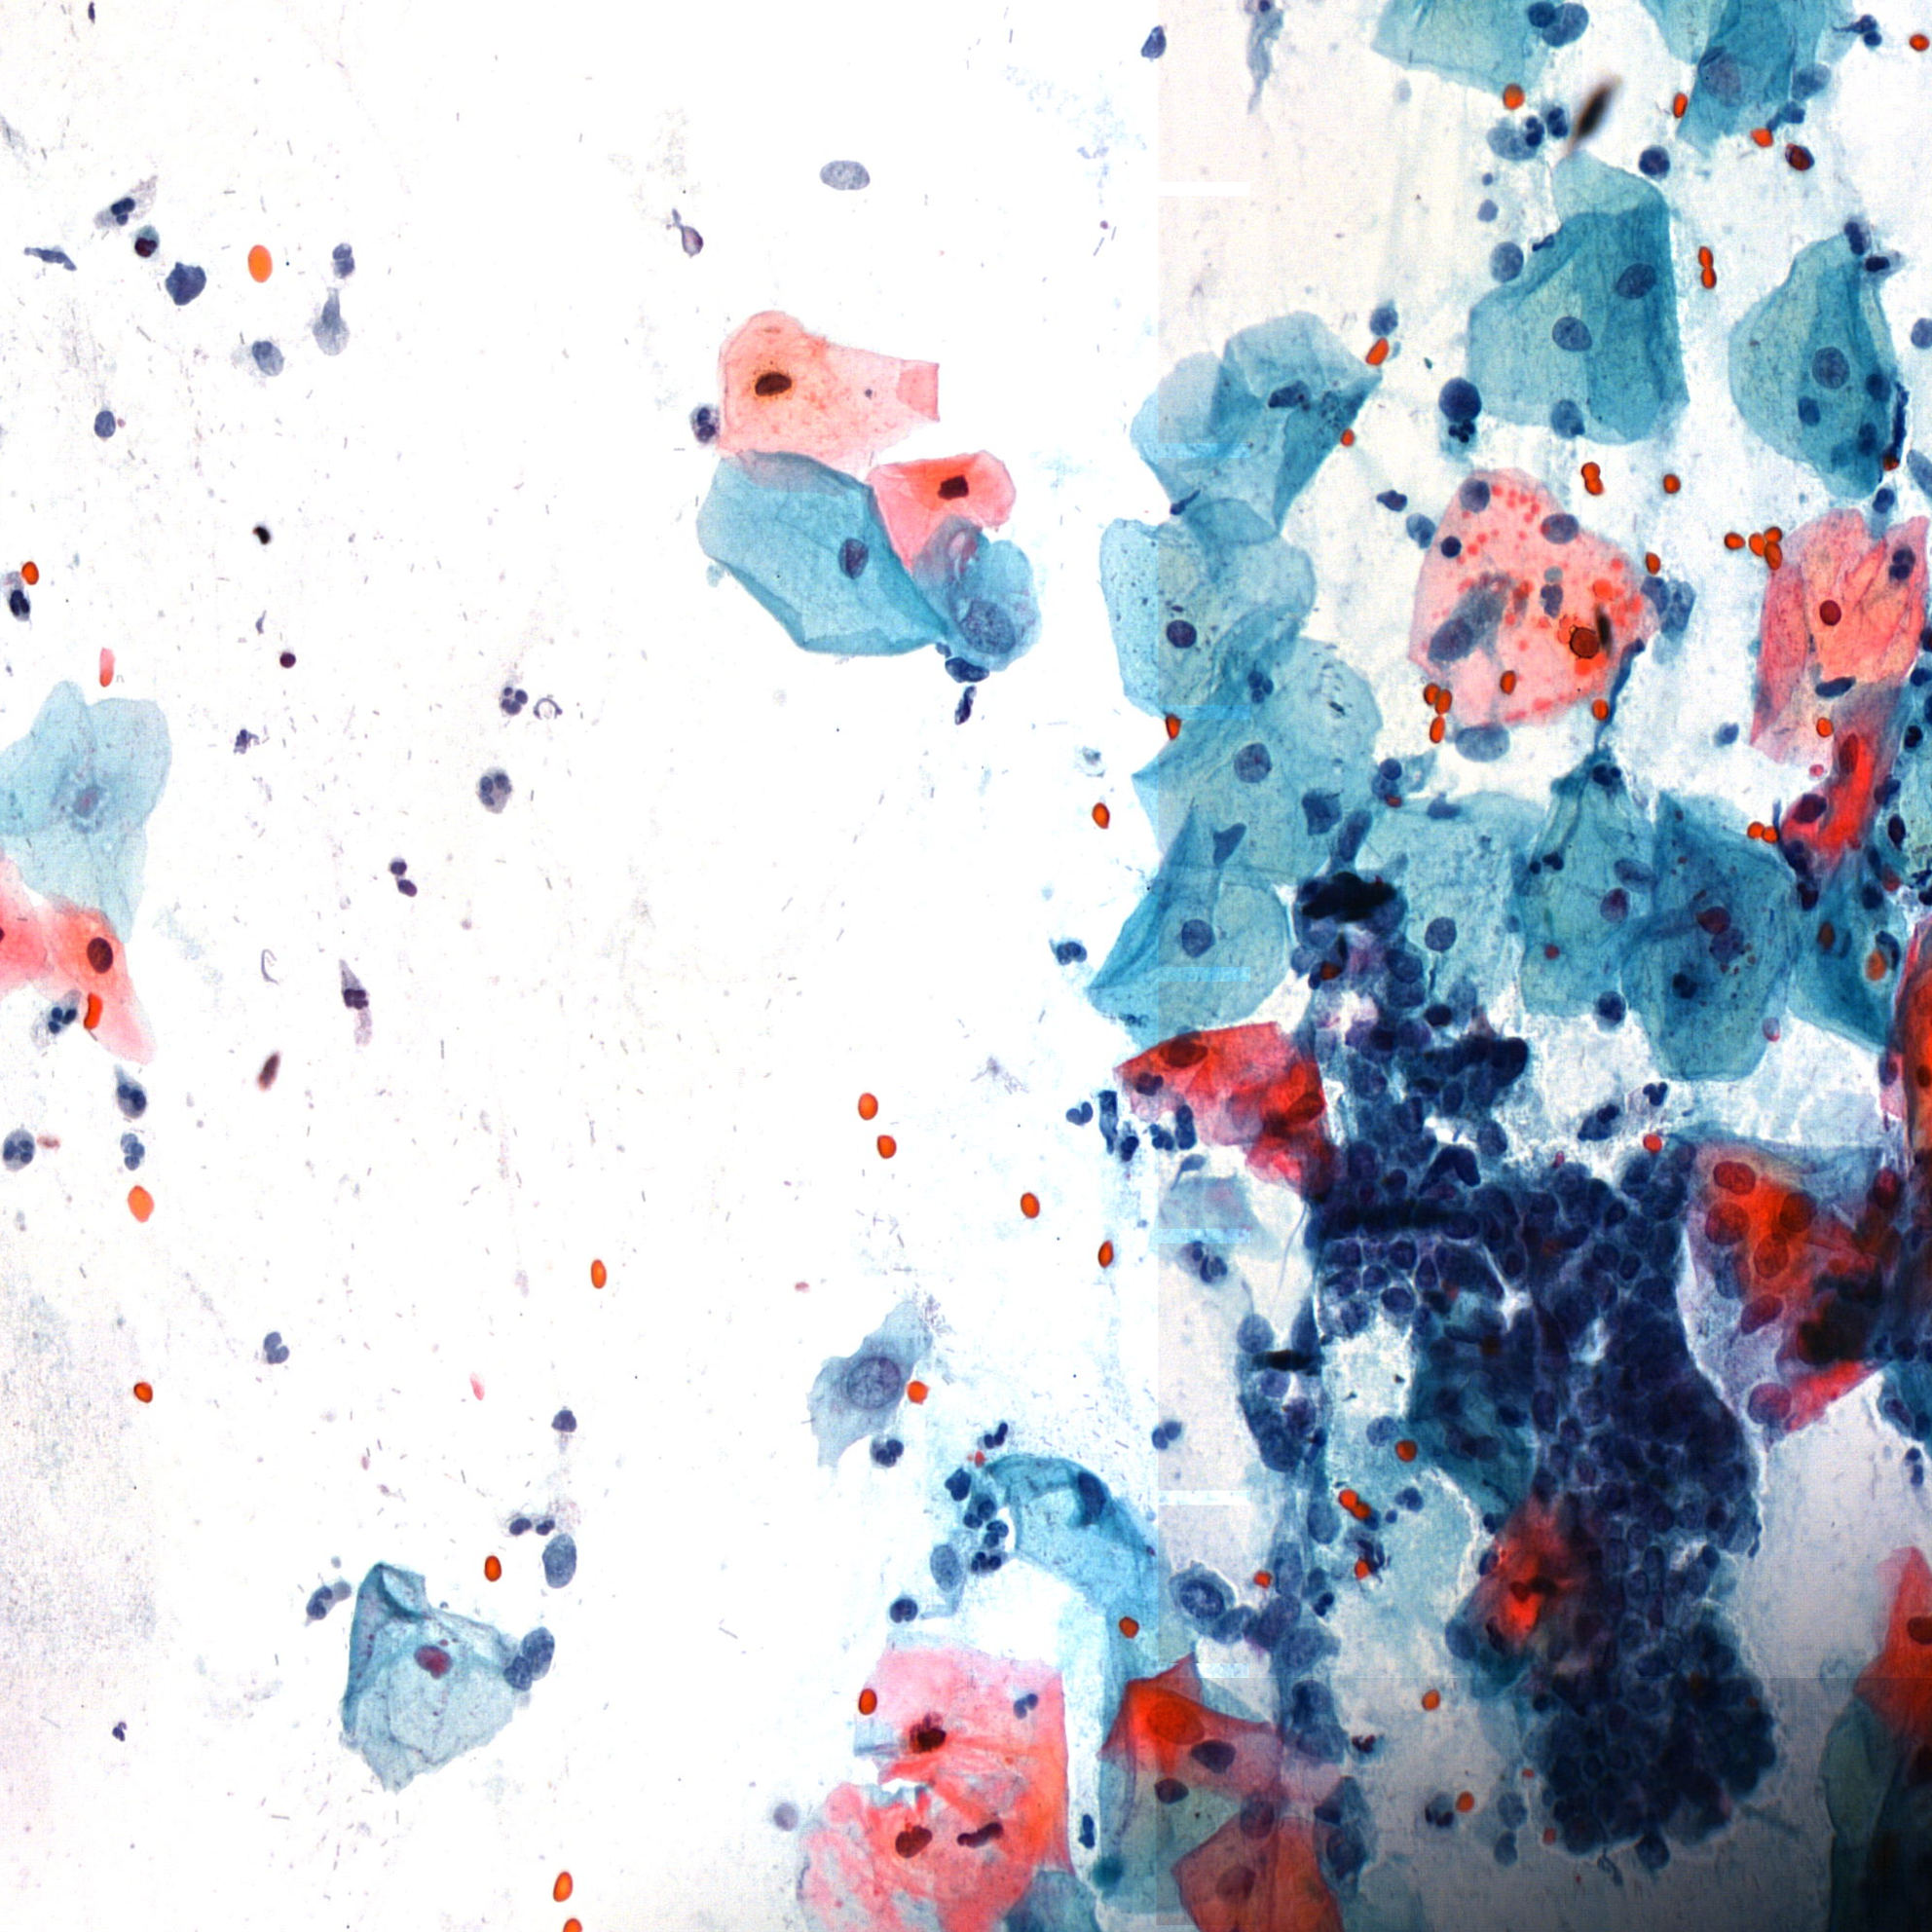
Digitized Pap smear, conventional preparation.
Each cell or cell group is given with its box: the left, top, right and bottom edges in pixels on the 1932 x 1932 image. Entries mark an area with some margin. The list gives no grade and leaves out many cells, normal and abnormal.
Abnormal epithelial cells: left=728, top=1223, right=1021, bottom=1536
Normal, NILM: left=1374, top=71, right=1776, bottom=535; left=248, top=1478, right=640, bottom=1872